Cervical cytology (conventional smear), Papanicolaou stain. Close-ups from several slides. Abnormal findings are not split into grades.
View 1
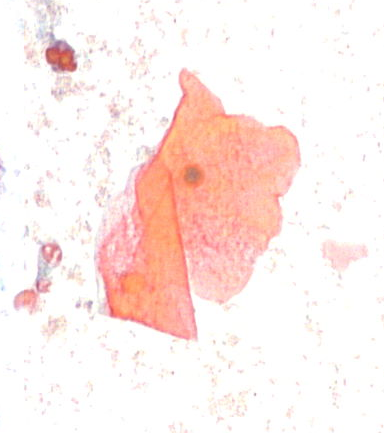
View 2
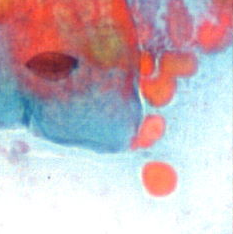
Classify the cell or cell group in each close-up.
View 1: no epithelial abnormality (NILM)
View 2: no epithelial abnormality (NILM)